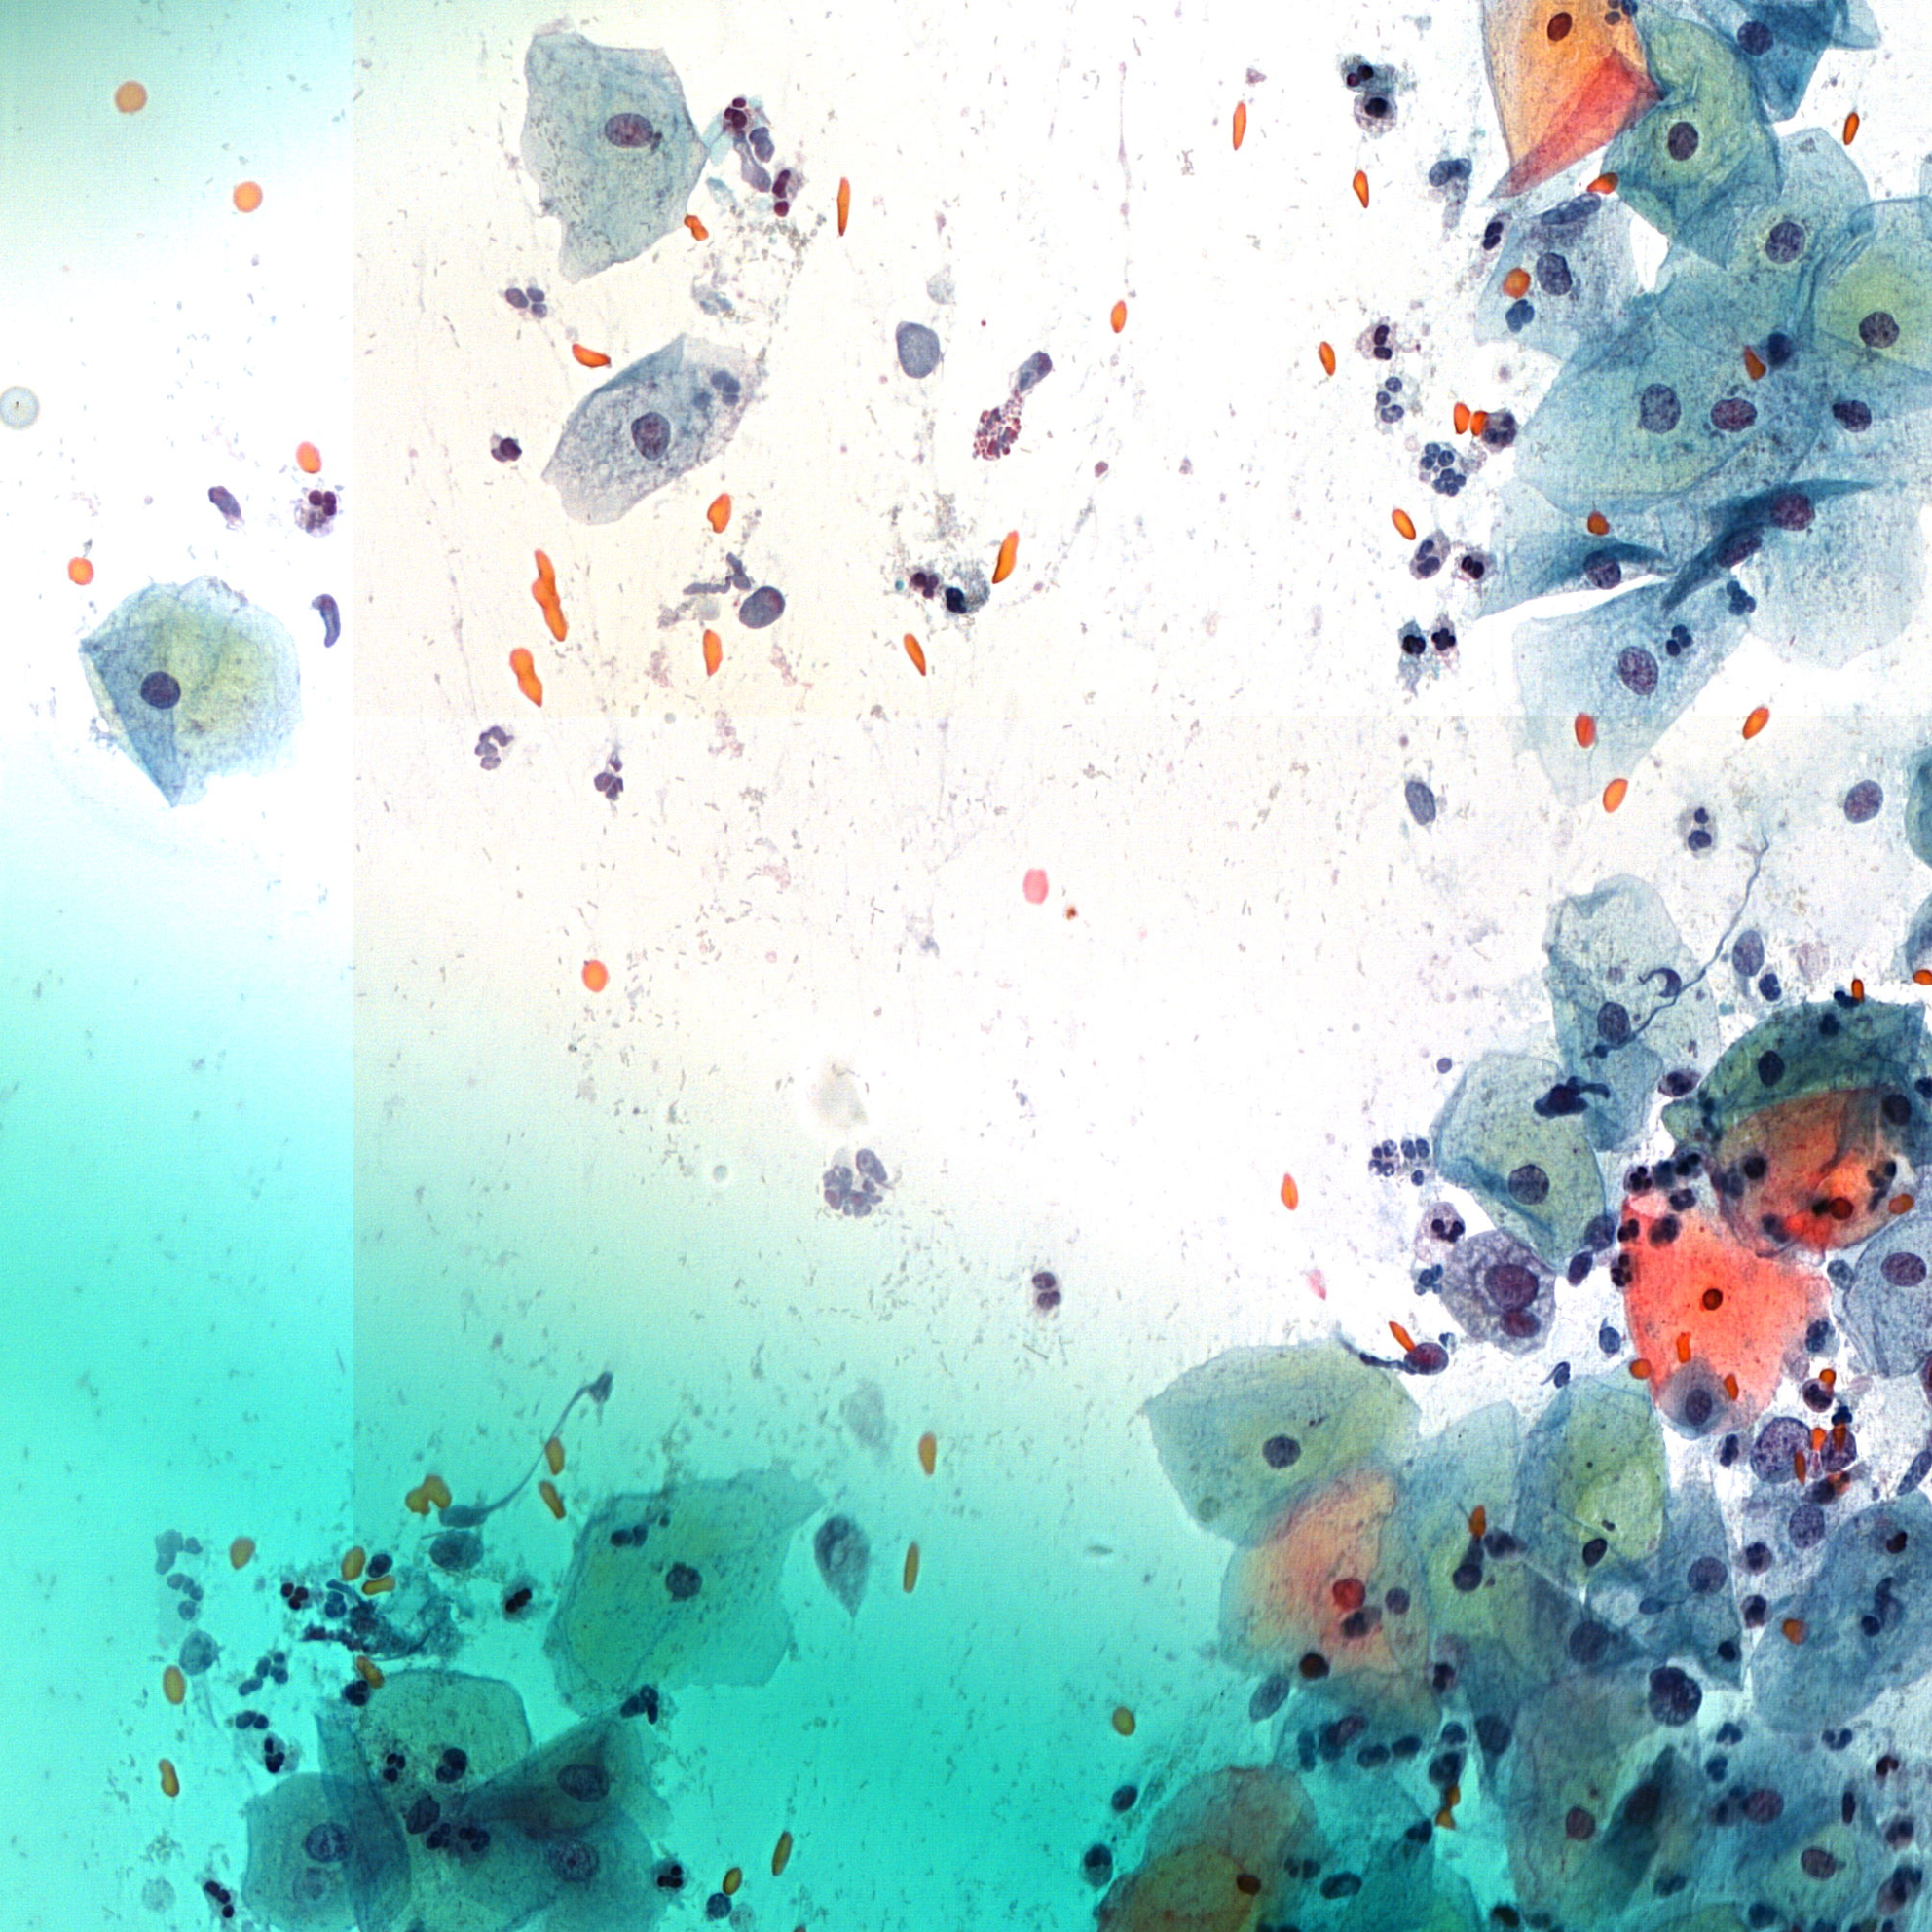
Papanicolaou-stained cervical smear.
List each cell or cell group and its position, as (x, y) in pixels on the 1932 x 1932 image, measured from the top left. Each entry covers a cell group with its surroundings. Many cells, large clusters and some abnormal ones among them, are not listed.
Negative for intraepithelial lesion or malignancy (NILM): (1801, 51); (613, 173); (1628, 657); (189, 687); (1791, 1111); (1894, 1308); (1836, 1684)